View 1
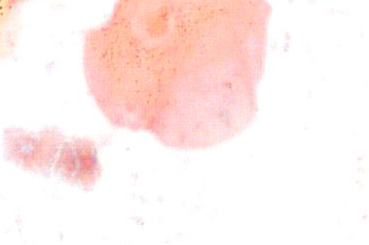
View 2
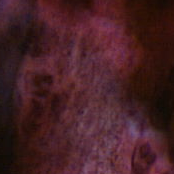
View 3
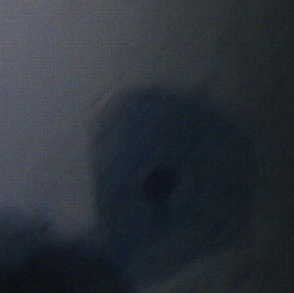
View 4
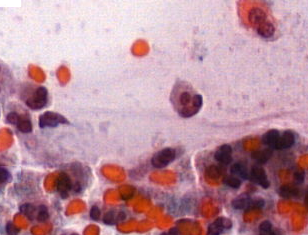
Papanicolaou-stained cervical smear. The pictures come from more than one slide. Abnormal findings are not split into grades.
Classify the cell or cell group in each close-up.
View 1: not interpretable
View 2: not interpretable
View 3: not interpretable
View 4: not interpretable